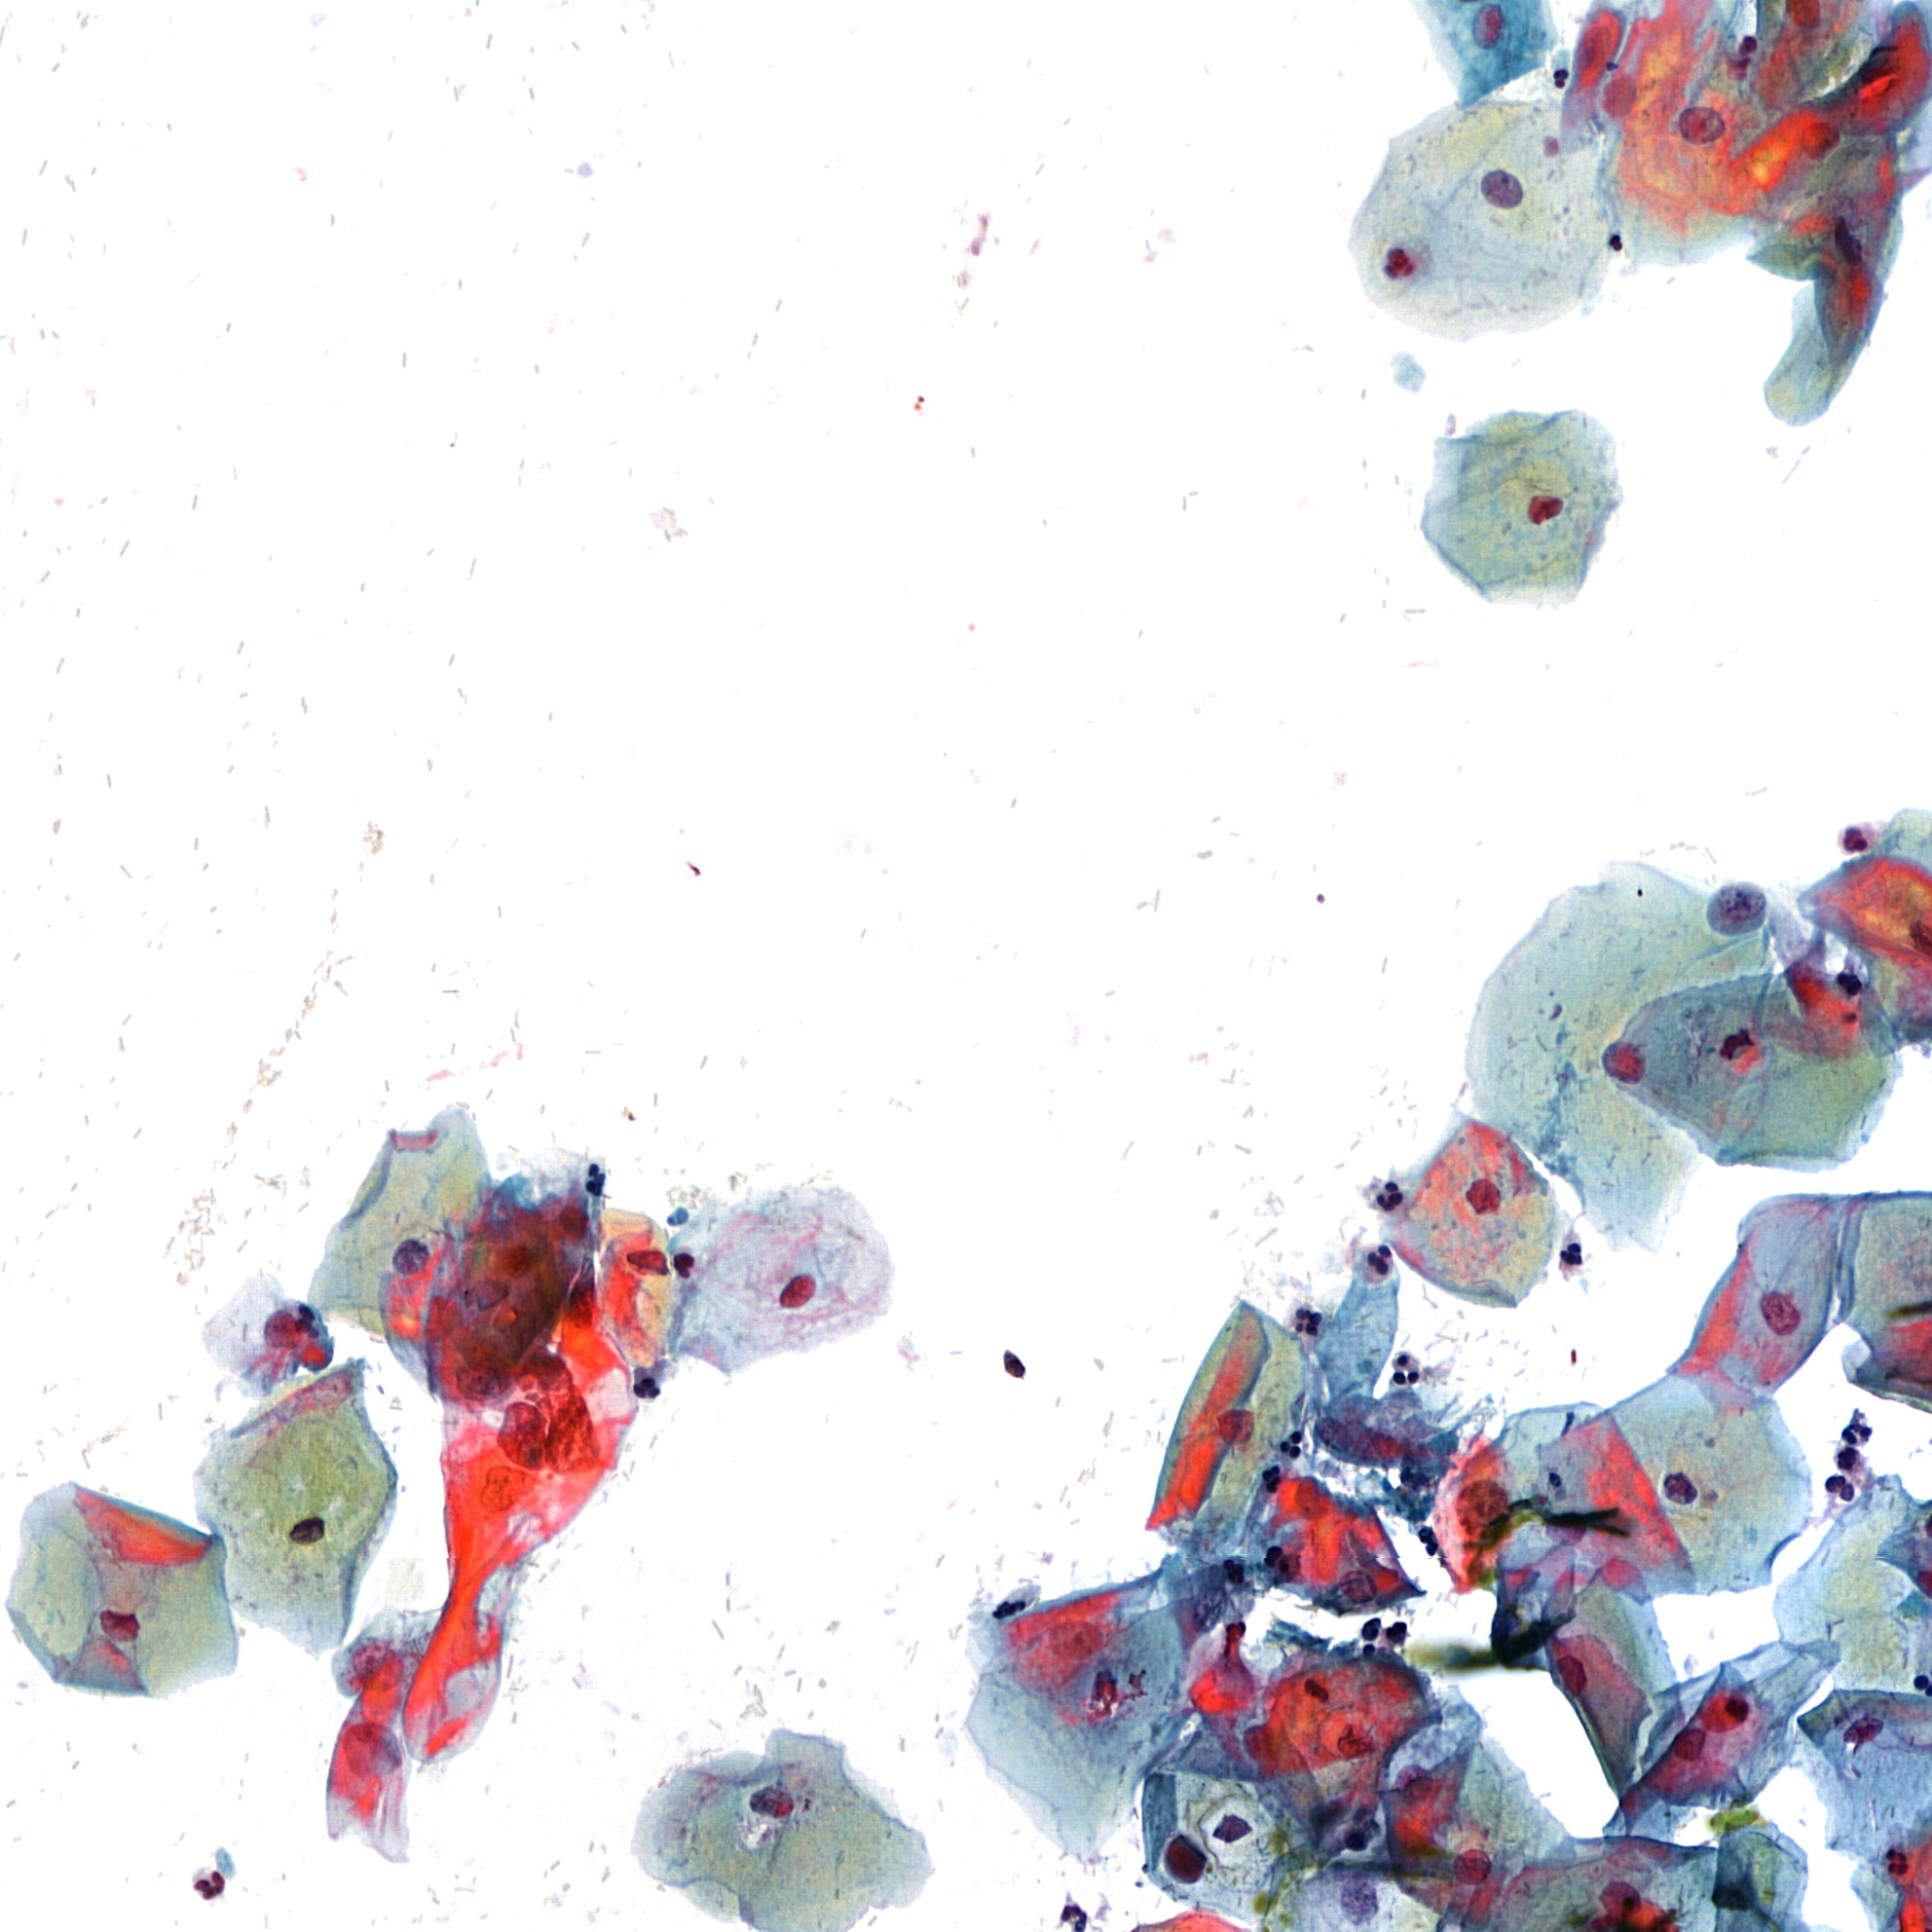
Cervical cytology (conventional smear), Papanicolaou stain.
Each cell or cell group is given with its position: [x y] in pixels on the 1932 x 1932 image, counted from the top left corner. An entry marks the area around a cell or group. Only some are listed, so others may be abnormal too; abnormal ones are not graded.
- [1498 45]: normal cells (NILM)
- [1642 114]: normal cells (NILM)
- [1882 251]: normal cells (NILM)
- [1523 504]: normal cells (NILM)
- [1463 1228]: normal cells (NILM)
- [536 1400]: epithelial cell abnormality
- [309 1449]: normal cells (NILM)
- [1724 1885]: normal cells (NILM)